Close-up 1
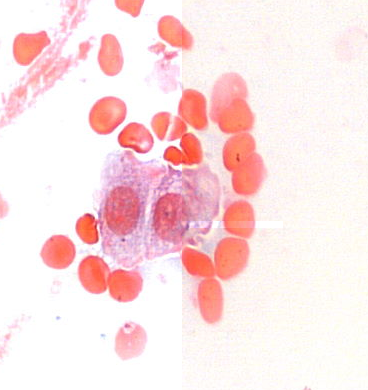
Cervical cytology (conventional smear), Papanicolaou stain.
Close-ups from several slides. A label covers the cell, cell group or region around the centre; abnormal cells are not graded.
Screening result: epithelial cell abnormality
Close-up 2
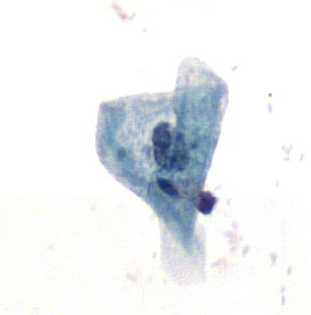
Screening result: epithelial cell abnormality